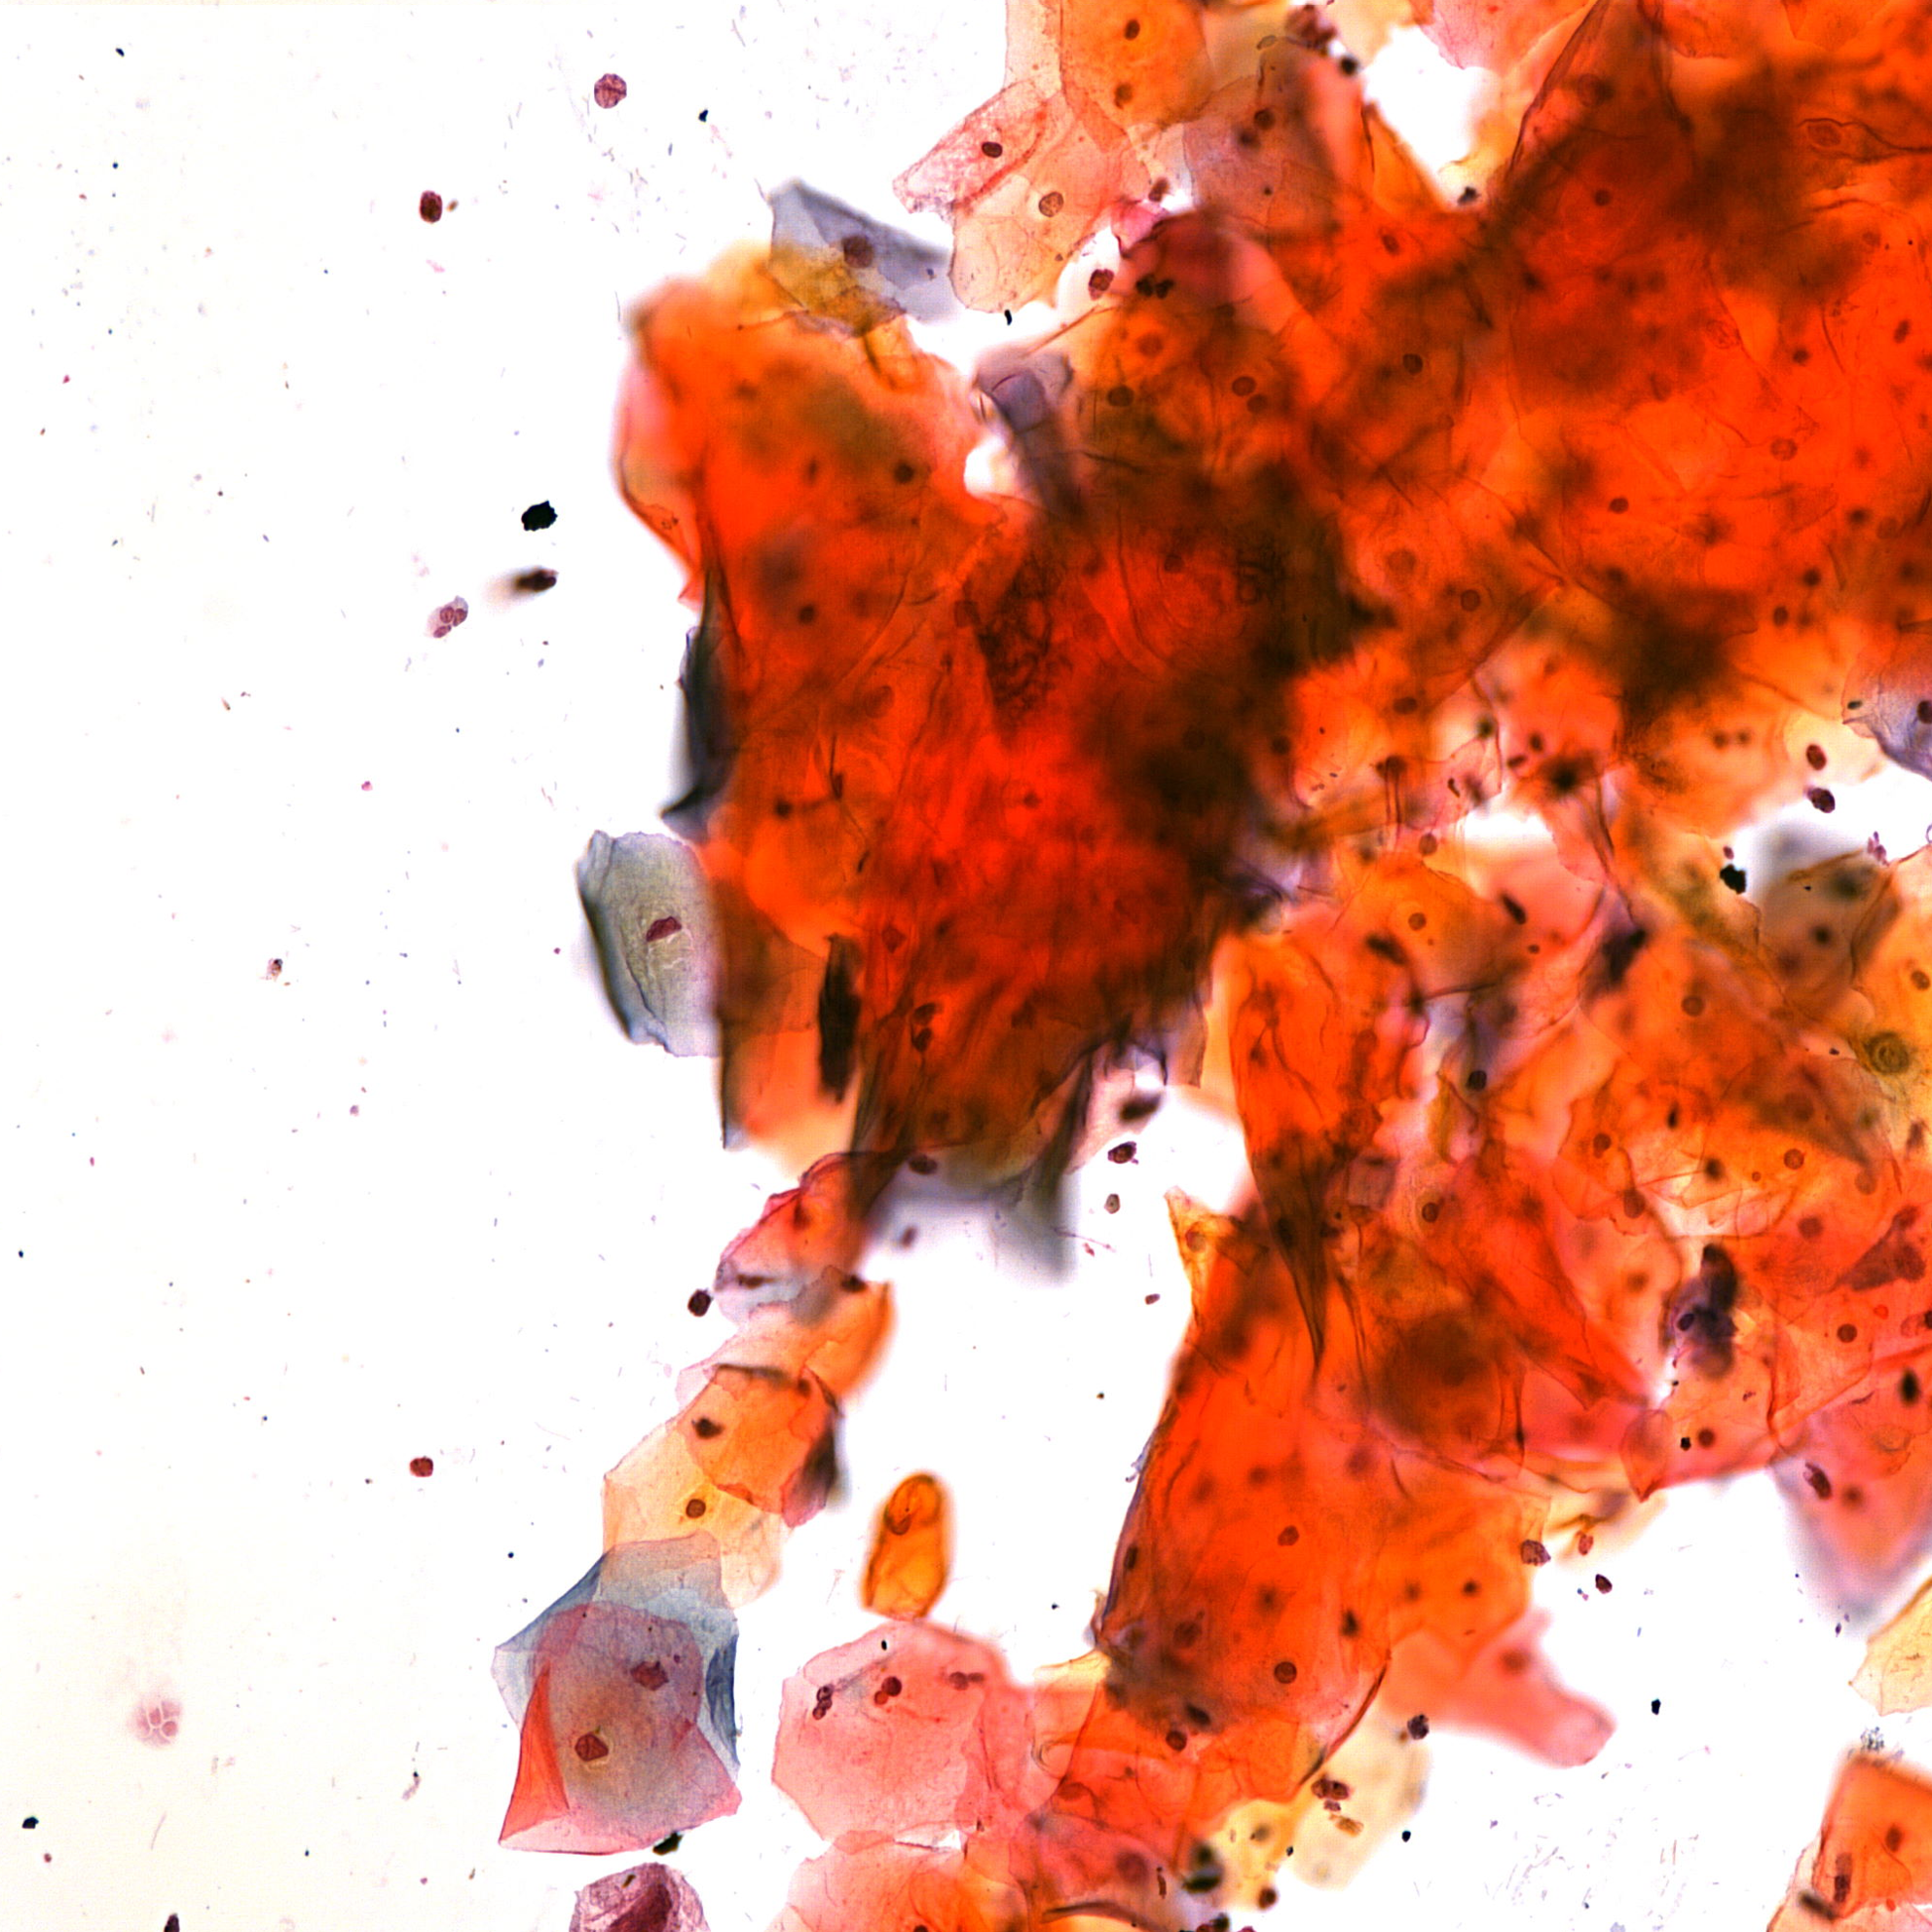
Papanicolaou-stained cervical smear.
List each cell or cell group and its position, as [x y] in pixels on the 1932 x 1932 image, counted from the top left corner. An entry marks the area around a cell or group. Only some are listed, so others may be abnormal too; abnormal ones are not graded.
Normal cells (NILM) at [864 254]
Normal cells (NILM) at [1031 406]
Normal cells (NILM) at [1904 725]
Normal cells (NILM) at [1826 903]
Normal cells (NILM) at [671 942]